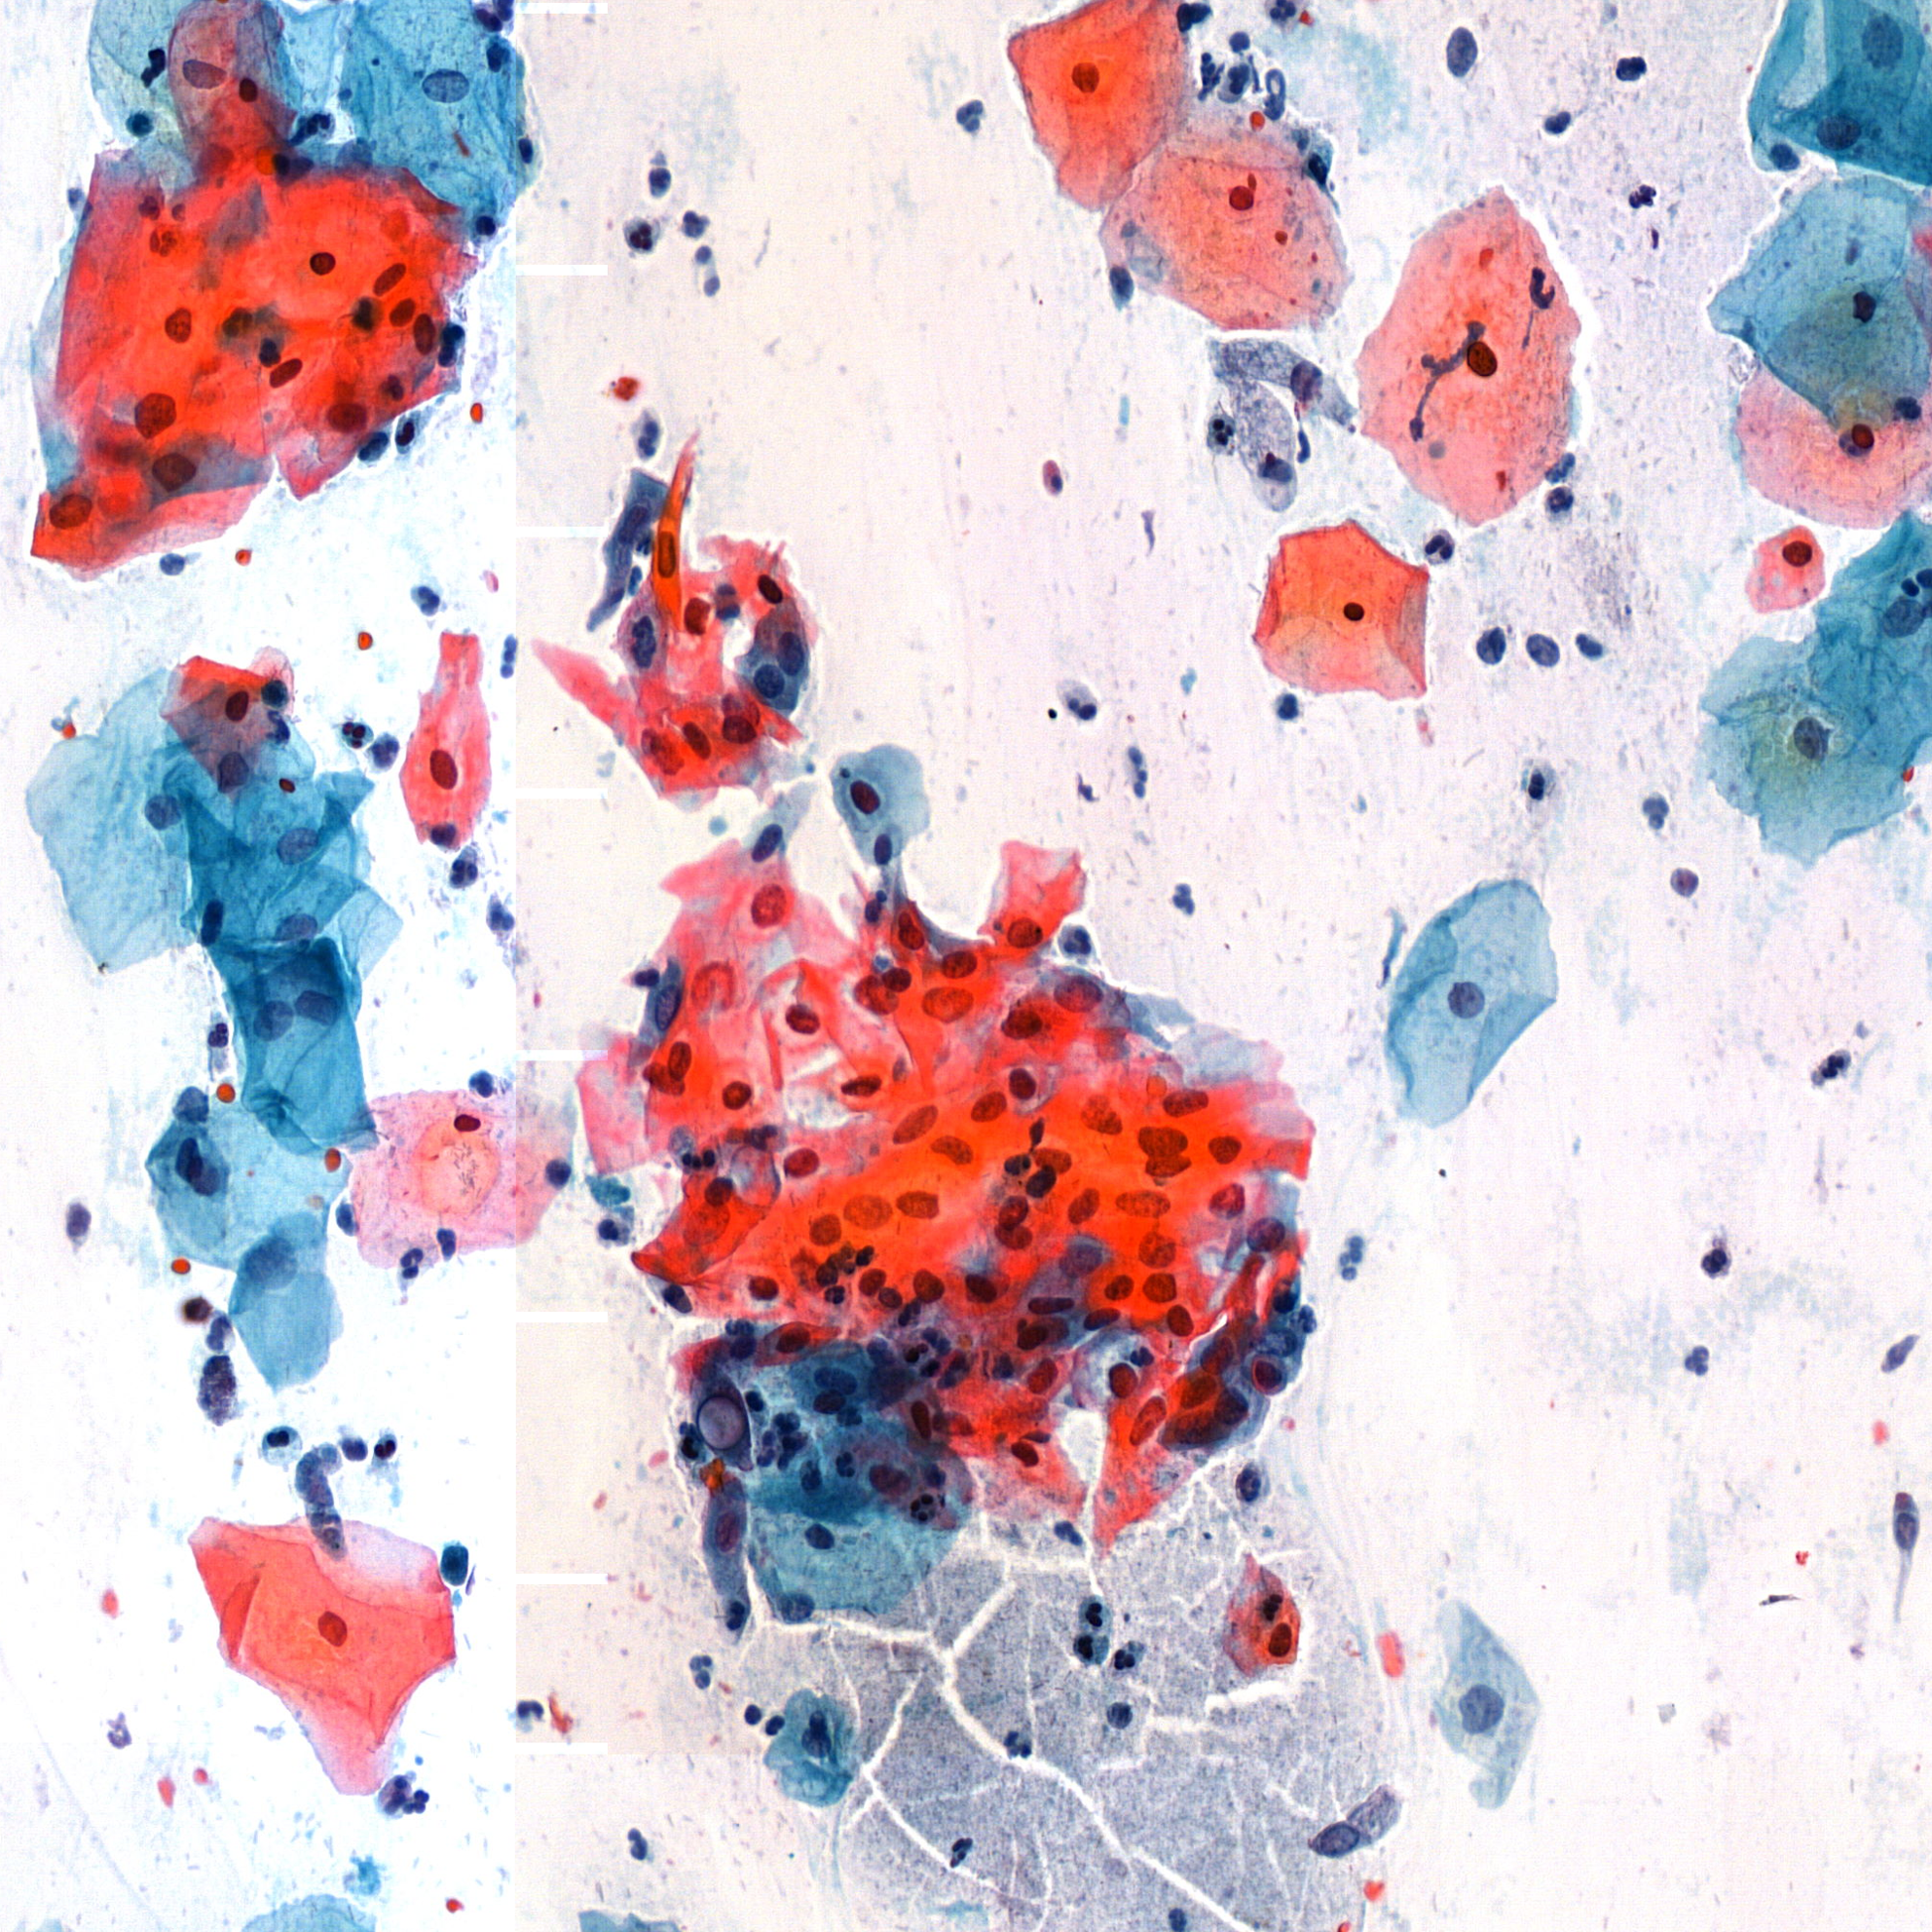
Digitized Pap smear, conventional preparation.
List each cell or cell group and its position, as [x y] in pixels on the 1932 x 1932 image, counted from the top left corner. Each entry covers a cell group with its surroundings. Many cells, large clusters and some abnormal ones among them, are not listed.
1. Normal cells (NILM): [1245 218]
2. Normal cells (NILM): [1789 304]
3. Normal cells (NILM): [1472 360]
4. Normal cells (NILM): [1773 693]
5. Normal cells (NILM): [1470 1000]
6. Normal cells (NILM): [827 1748]